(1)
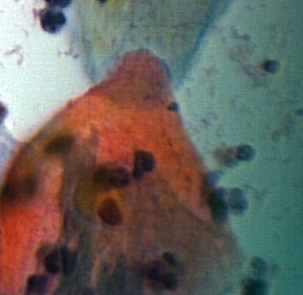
Papanicolaou-stained cervical smear.
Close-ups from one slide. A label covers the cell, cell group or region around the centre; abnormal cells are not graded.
{"screening_result": "normal cells (NILM)"}
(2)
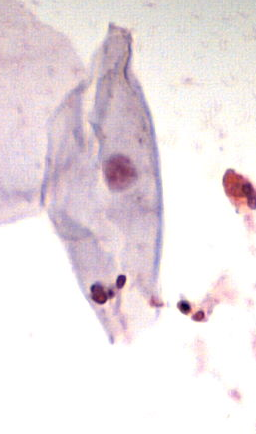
{"screening_result": "normal cells (NILM)"}
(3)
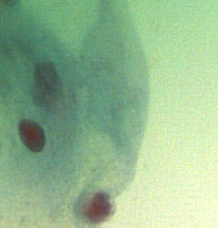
{"screening_result": "normal cells (NILM)"}